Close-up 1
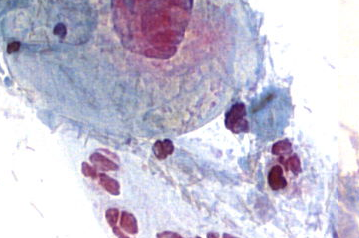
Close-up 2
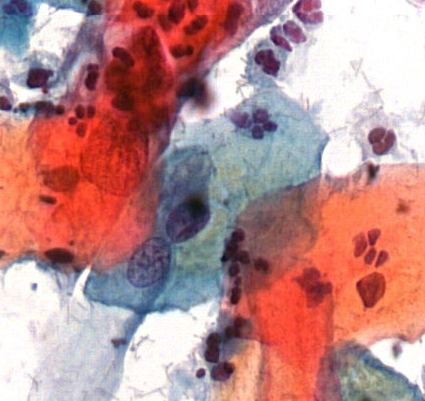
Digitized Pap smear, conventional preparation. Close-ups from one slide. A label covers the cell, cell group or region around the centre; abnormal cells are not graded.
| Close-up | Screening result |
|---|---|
| 1 | abnormal epithelial cells |
| 2 | normal, NILM |